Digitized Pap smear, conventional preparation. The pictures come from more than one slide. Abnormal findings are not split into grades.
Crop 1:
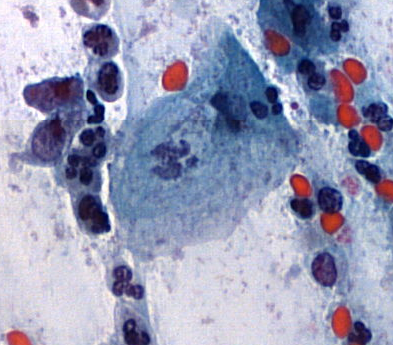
{"screening_result": "normal cells (NILM)"}
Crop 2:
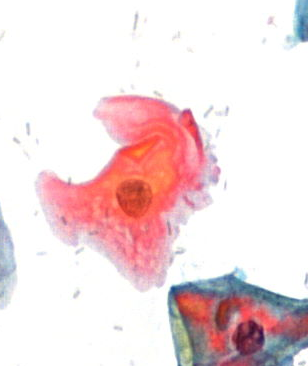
{"screening_result": "abnormal cells (epithelial cell abnormality)"}
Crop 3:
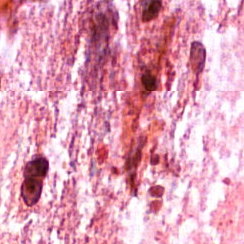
{"screening_result": "not interpretable"}
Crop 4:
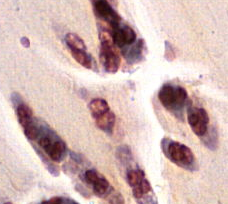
{"screening_result": "normal cells (NILM)"}